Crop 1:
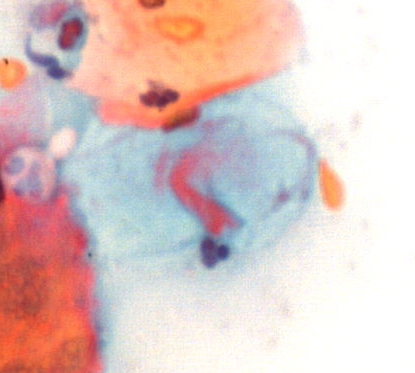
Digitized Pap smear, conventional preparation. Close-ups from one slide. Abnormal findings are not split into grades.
Screening result: not suitable for evaluation
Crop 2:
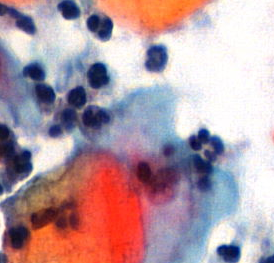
Screening result: not suitable for evaluation
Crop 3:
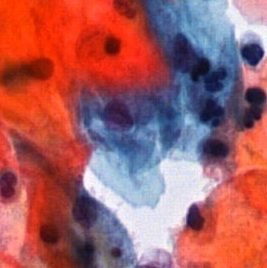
Screening result: not suitable for evaluation
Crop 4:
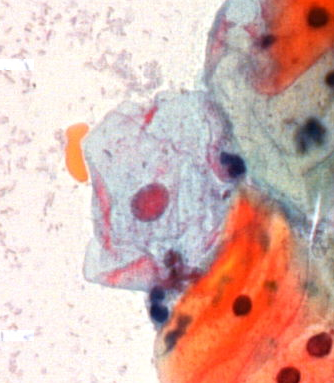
Screening result: negative for intraepithelial lesion or malignancy (NILM)
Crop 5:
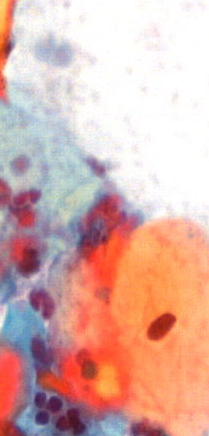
Screening result: negative for intraepithelial lesion or malignancy (NILM)
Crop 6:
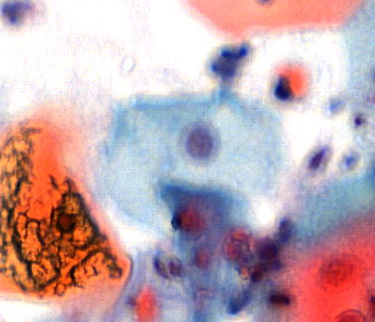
Screening result: not suitable for evaluation